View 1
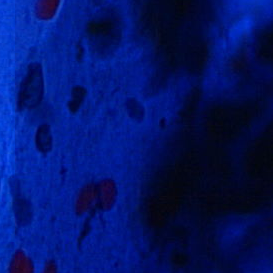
Digitized Pap smear, conventional preparation.
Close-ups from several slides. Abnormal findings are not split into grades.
Classified as unsuitable for assessment.
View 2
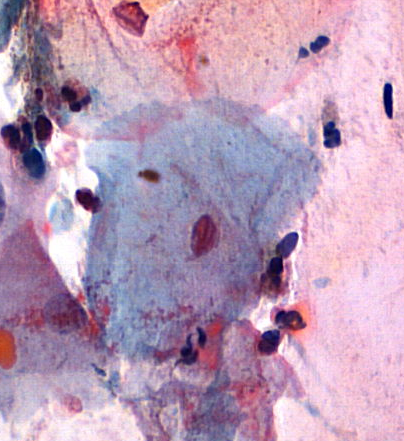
Interpretation: negative for intraepithelial lesion or malignancy (NILM).
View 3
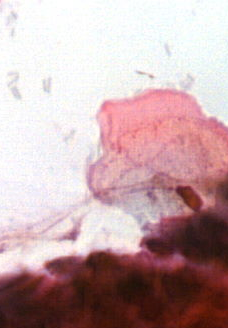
Unsuitable for assessment.
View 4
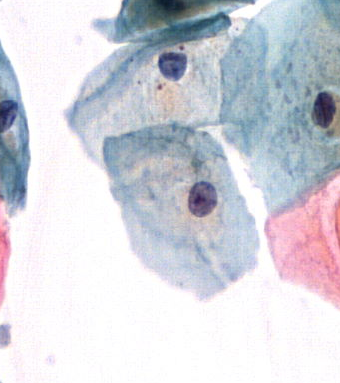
Seen here: negative for intraepithelial lesion or malignancy (NILM).
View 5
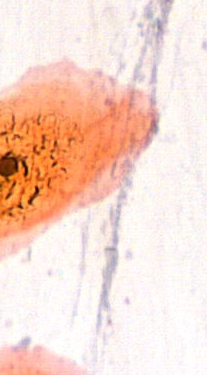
Negative for intraepithelial lesion or malignancy (NILM).